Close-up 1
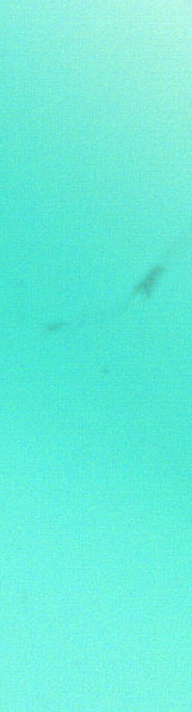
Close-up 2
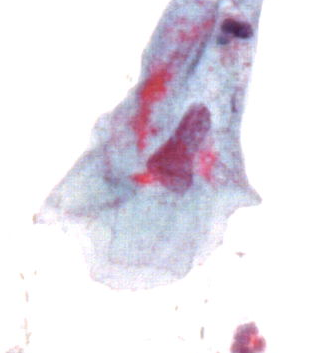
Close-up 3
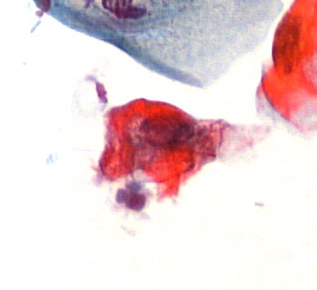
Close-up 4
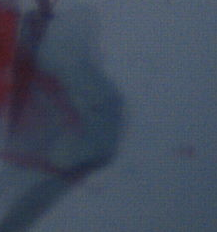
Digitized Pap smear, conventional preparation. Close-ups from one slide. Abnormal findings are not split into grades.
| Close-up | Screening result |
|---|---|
| 1 | not interpretable |
| 2 | abnormal epithelial cells |
| 3 | abnormal epithelial cells |
| 4 | not interpretable |